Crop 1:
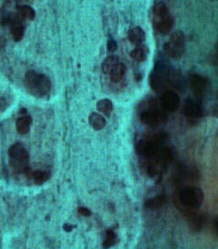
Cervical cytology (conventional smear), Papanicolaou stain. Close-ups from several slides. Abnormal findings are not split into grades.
Read as unsuitable for assessment.
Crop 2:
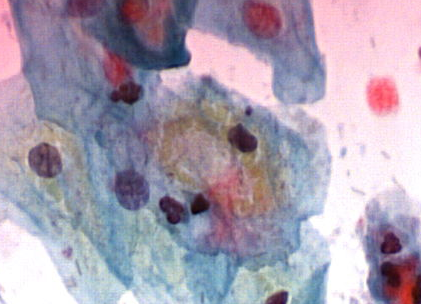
Read as normal, NILM.
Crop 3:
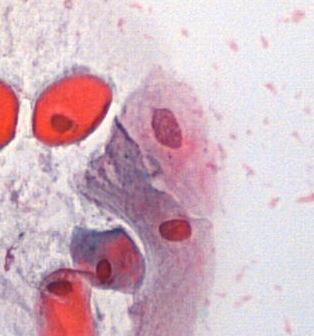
Read as abnormal cells (epithelial cell abnormality).
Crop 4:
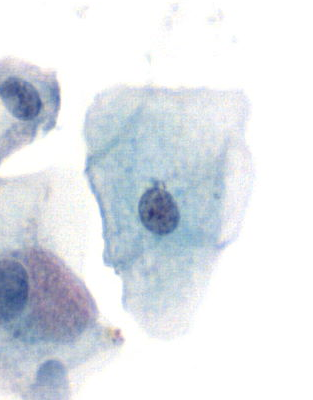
Interpretation: normal, NILM.
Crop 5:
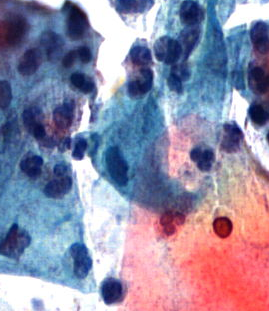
Classified as normal, NILM.
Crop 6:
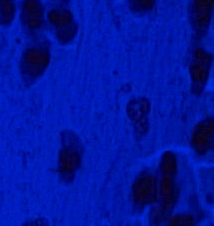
Interpretation: unsuitable for assessment.
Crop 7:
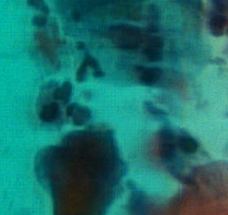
Read as unsuitable for assessment.
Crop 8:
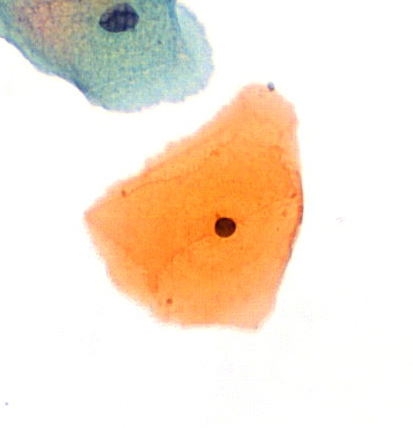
Normal, NILM.